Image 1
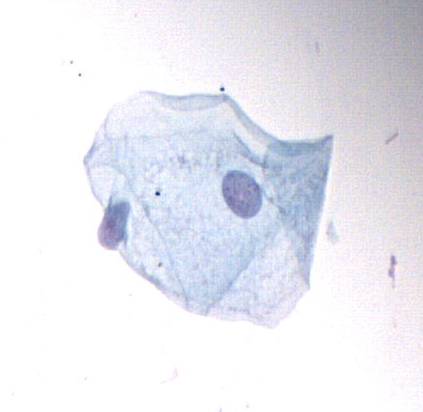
Cervical cytology (conventional smear), Papanicolaou stain.
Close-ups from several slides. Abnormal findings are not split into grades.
Seen here: negative for intraepithelial lesion or malignancy (NILM).
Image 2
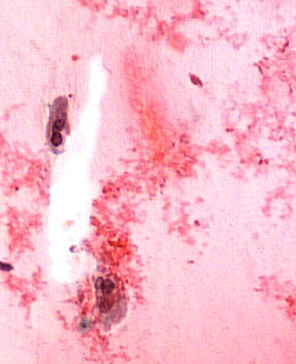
Interpretation: unsuitable for assessment.
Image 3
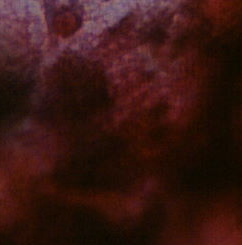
Classified as unsuitable for assessment.
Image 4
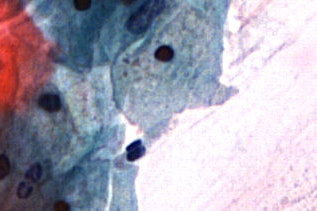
Interpretation: negative for intraepithelial lesion or malignancy (NILM).
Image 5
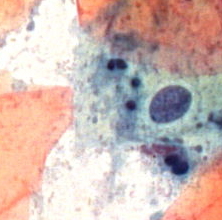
Seen here: abnormal epithelial cells.